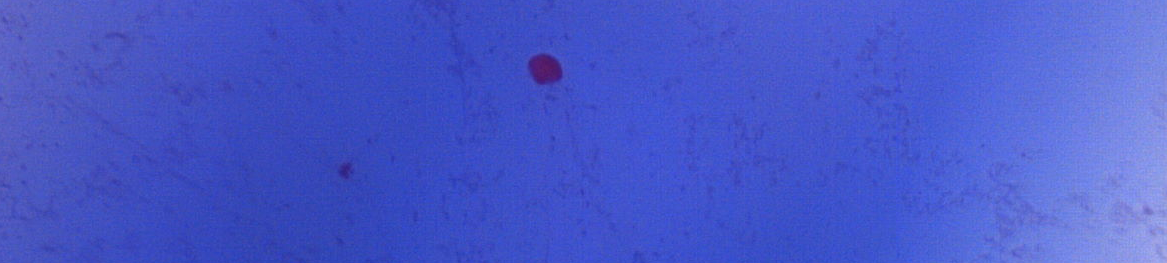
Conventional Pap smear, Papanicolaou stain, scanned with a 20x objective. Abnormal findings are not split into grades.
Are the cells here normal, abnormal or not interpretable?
Not interpretable.